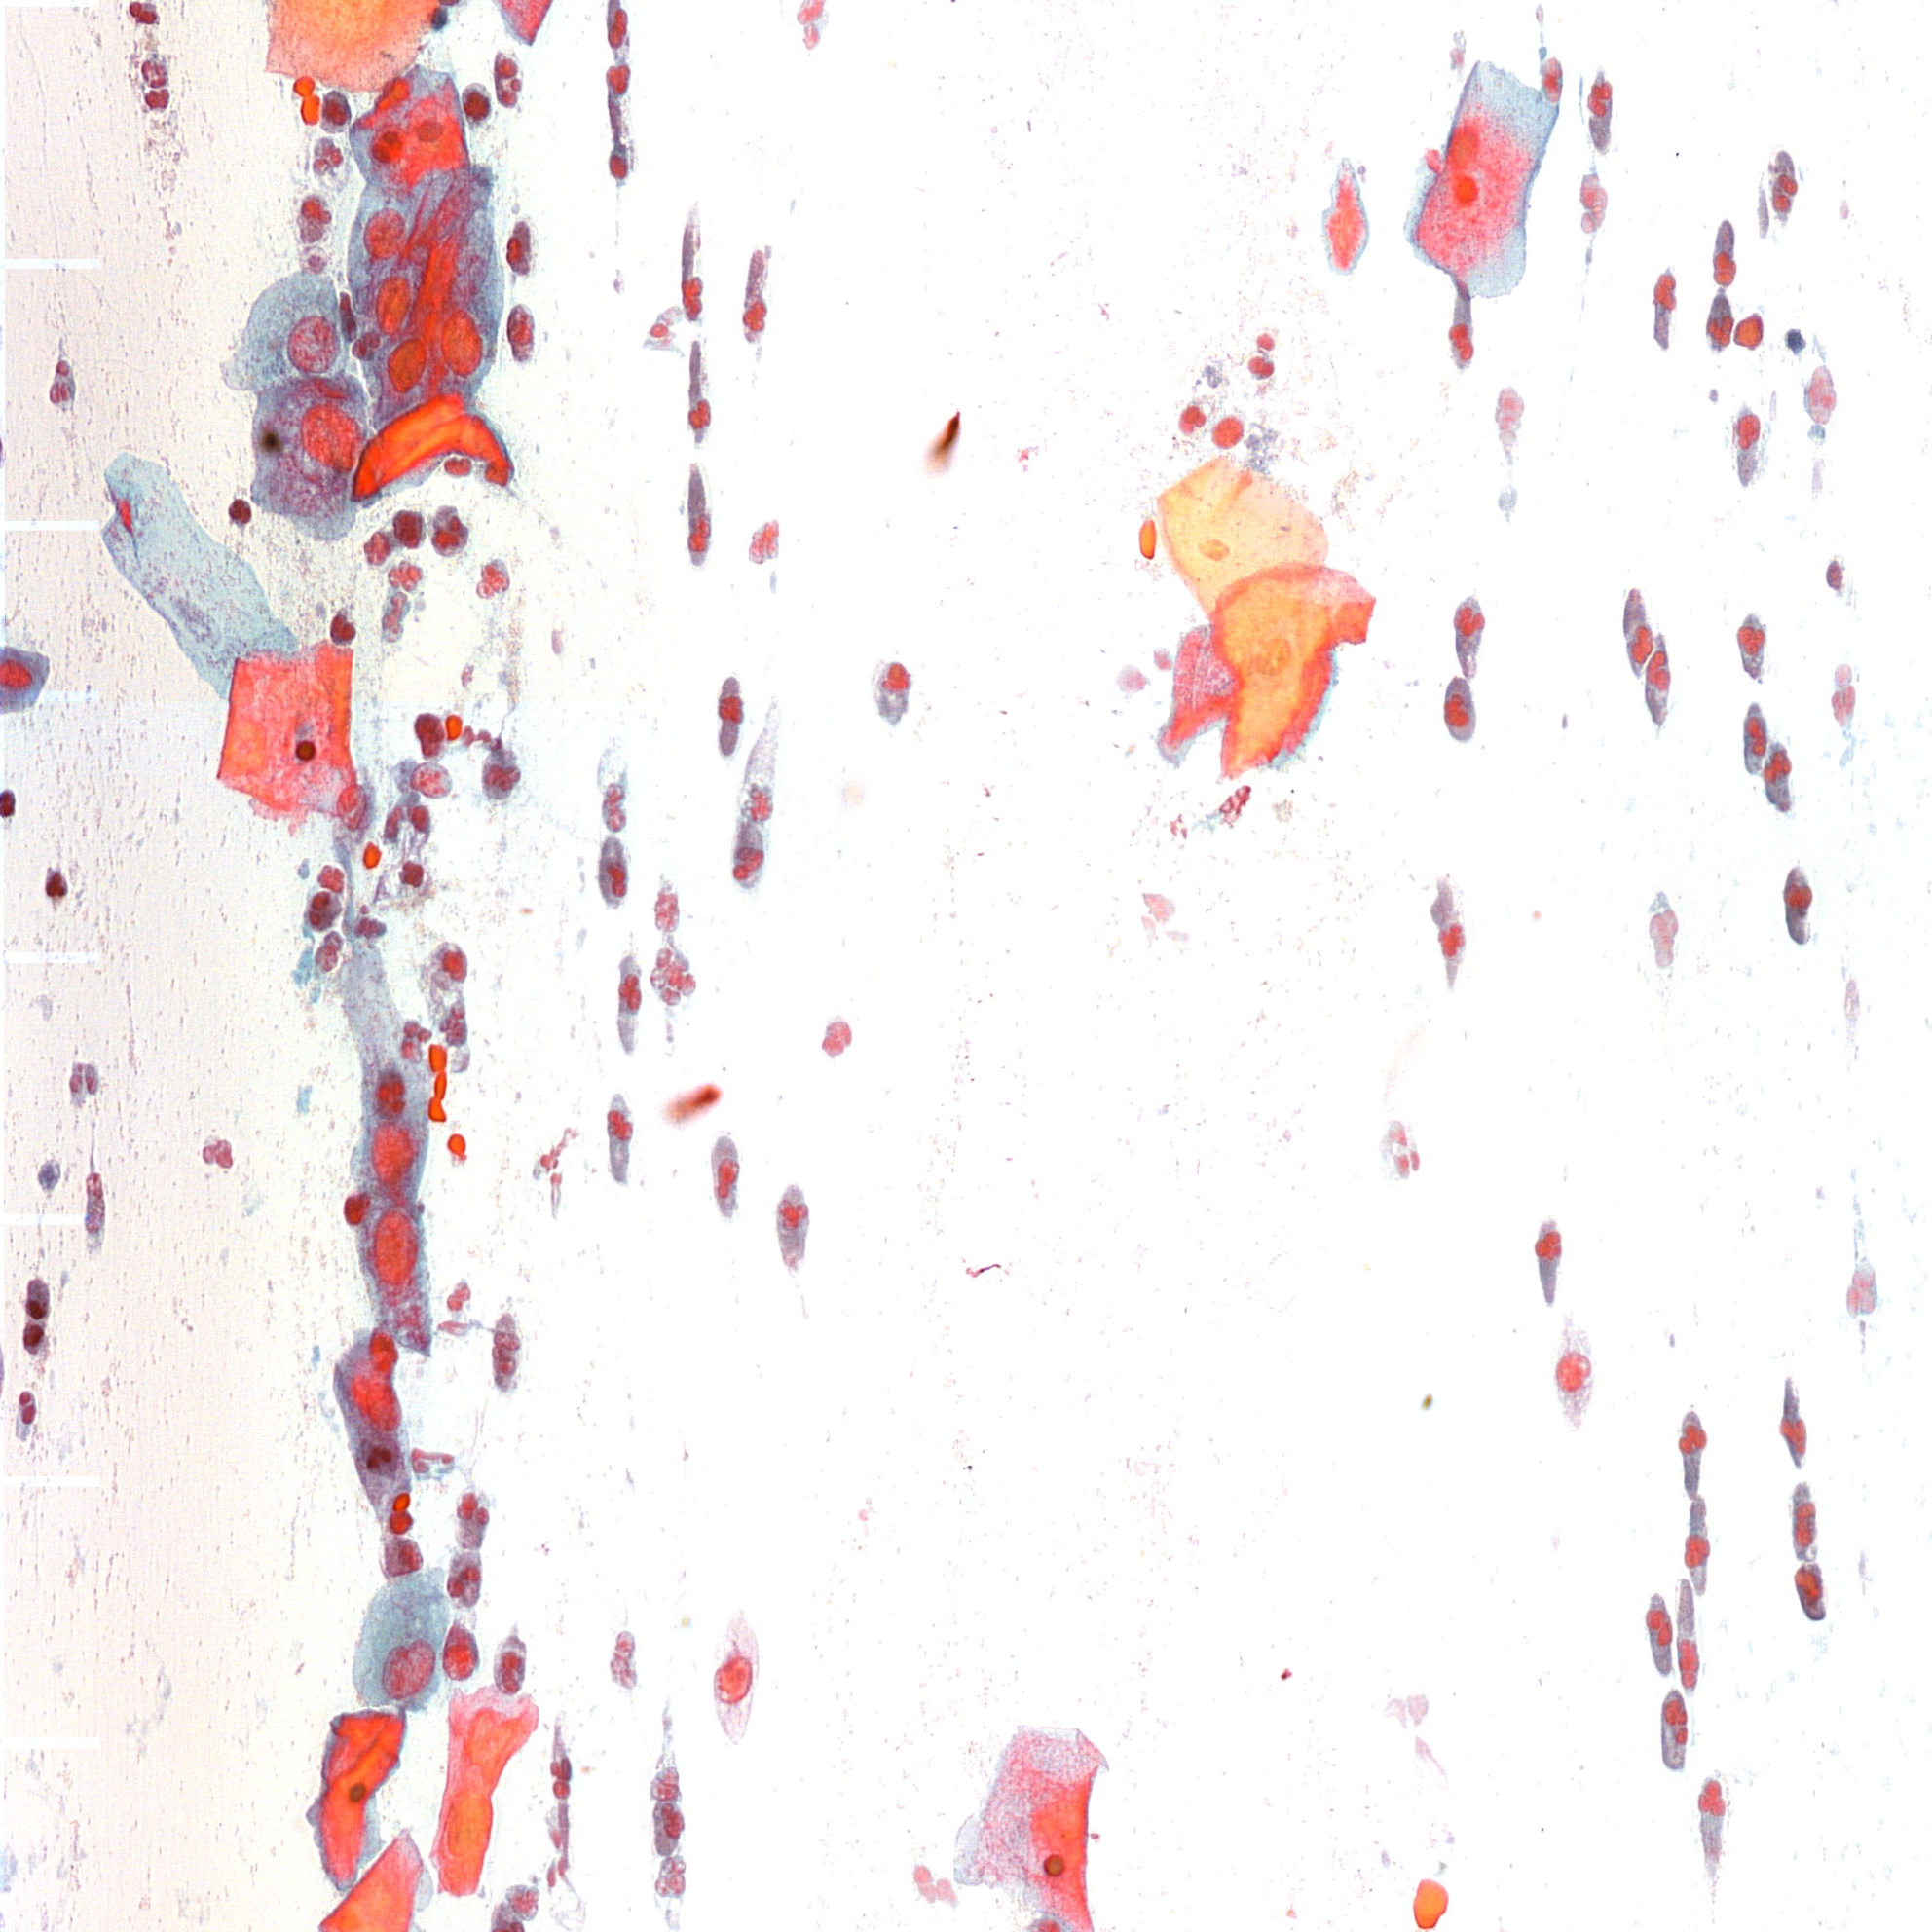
Digitized Pap smear, conventional preparation.
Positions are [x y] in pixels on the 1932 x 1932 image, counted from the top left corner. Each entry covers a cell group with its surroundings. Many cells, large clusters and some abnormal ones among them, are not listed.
- [298 738]: negative for intraepithelial lesion or malignancy (NILM)
- [475 1762]: abnormal cells (epithelial cell abnormality)
- [1053 1808]: negative for intraepithelial lesion or malignancy (NILM)